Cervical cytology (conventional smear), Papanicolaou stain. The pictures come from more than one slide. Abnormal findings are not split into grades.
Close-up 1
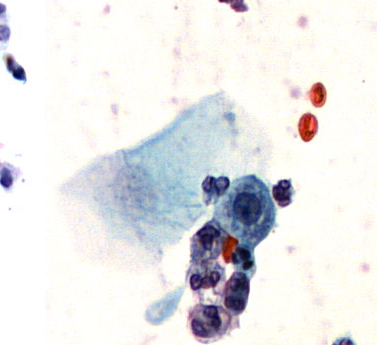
Screening result: negative for intraepithelial lesion or malignancy (NILM)
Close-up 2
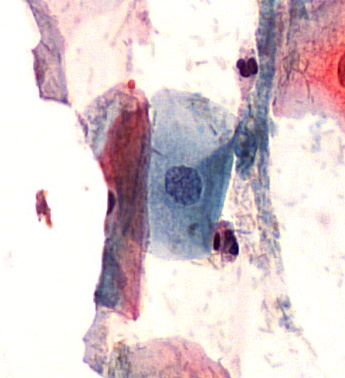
Screening result: negative for intraepithelial lesion or malignancy (NILM)
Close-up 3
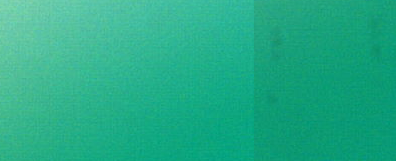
Screening result: not suitable for evaluation